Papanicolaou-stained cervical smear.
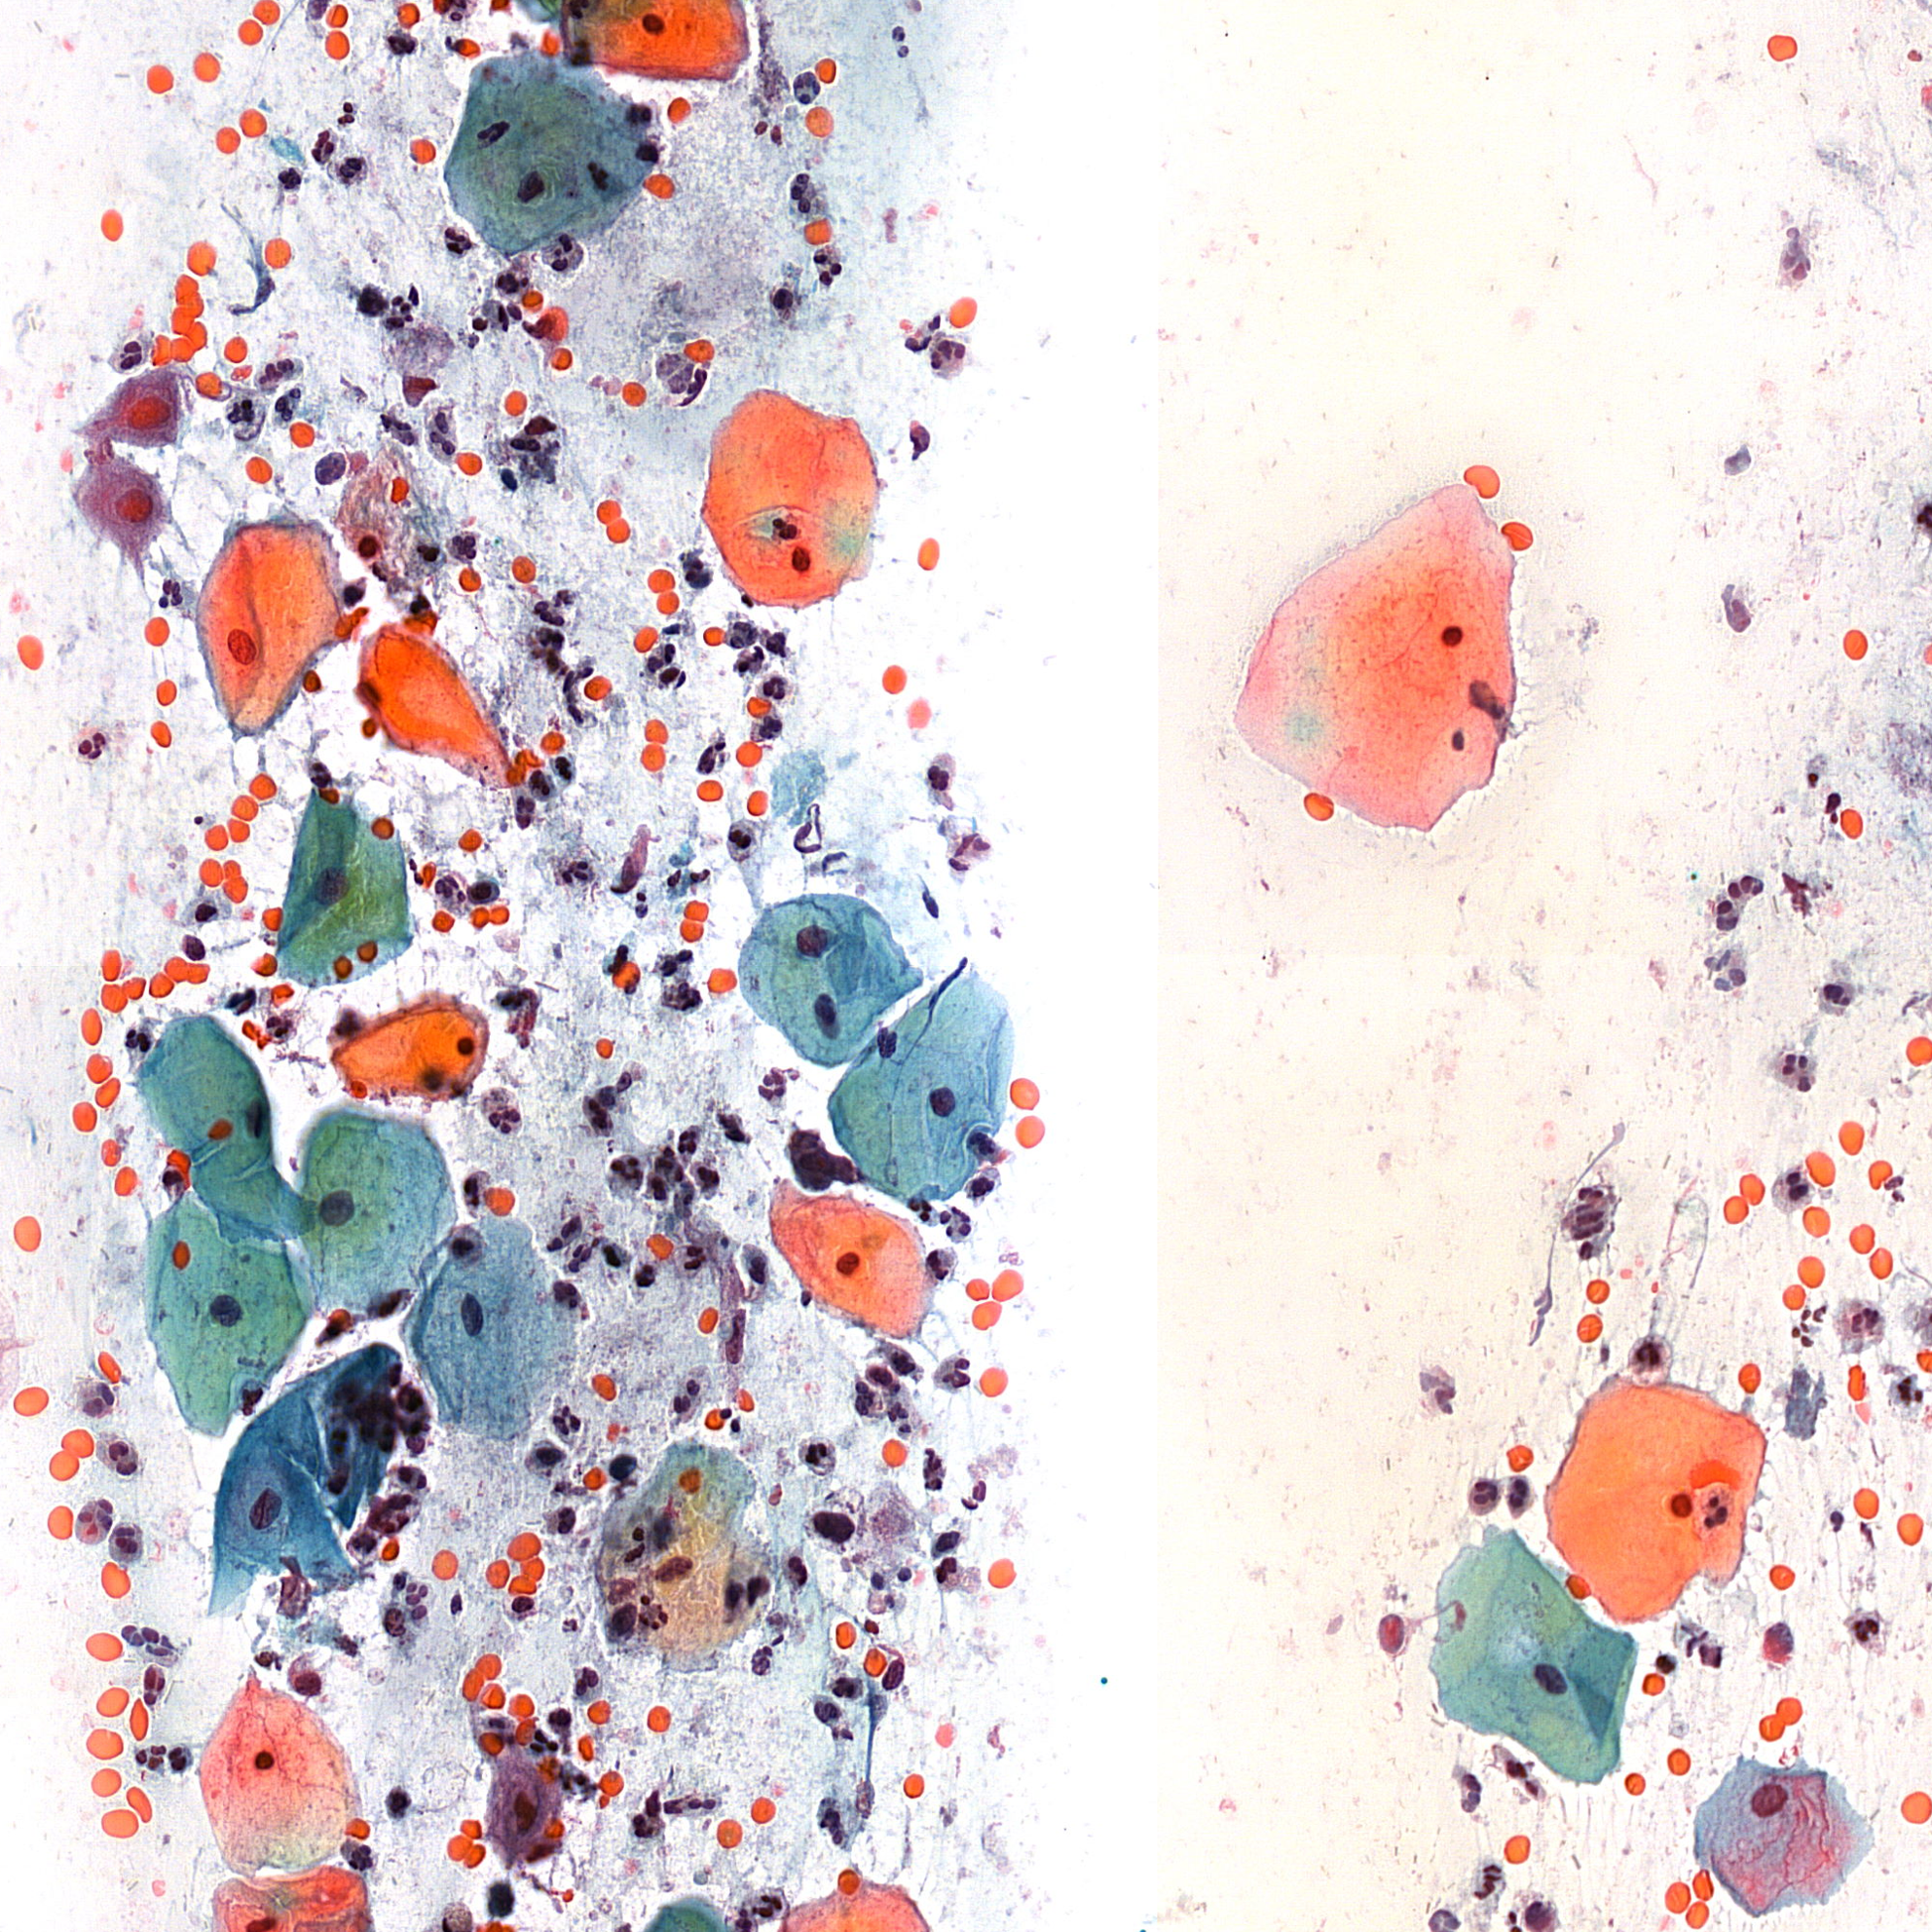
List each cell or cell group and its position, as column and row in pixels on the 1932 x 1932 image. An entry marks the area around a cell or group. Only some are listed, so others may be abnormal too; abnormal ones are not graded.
1. Normal cells (NILM): column 678, row 40
2. Normal cells (NILM): column 553, row 180
3. Abnormal epithelial cells: column 91, row 501
4. Normal cells (NILM): column 790, row 503
5. Normal cells (NILM): column 1406, row 675
6. Normal cells (NILM): column 411, row 1057
7. Normal cells (NILM): column 297, row 1492
8. Normal cells (NILM): column 1658, row 1497
9. Normal cells (NILM): column 1529, row 1664
10. Normal cells (NILM): column 279, row 1757
11. Normal cells (NILM): column 1771, row 1834